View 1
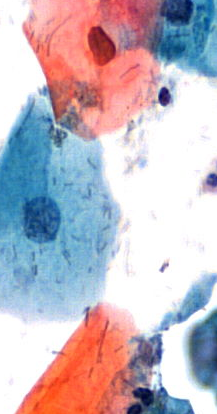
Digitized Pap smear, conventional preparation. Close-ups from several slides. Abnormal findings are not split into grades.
Seen here: normal, NILM.
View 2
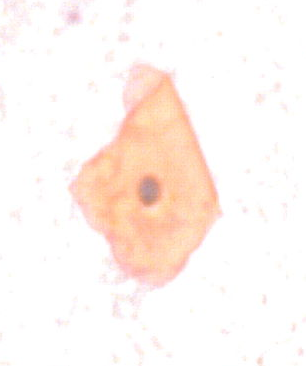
Seen here: normal, NILM.
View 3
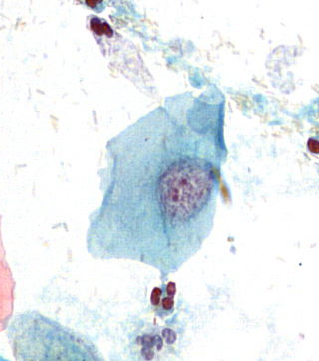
Epithelial cell abnormality.
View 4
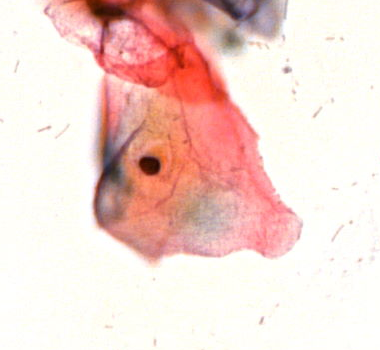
Seen here: normal, NILM.
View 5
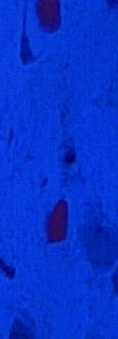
Interpretation: not suitable for evaluation.